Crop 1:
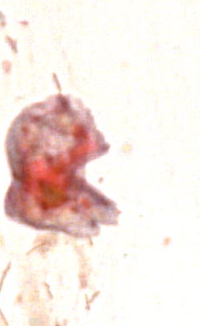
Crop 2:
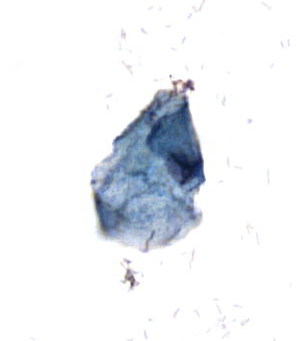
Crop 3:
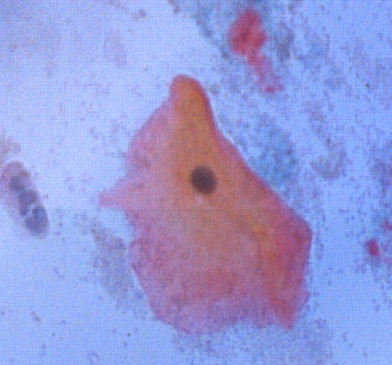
Papanicolaou-stained cervical smear.
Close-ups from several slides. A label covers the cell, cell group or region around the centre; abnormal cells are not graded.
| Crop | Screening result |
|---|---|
| 1 | not suitable for evaluation |
| 2 | normal cells (NILM) |
| 3 | normal cells (NILM) |